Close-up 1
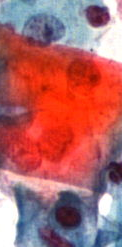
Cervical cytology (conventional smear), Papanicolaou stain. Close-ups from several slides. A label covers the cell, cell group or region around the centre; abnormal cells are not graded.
Screening result: normal, NILM
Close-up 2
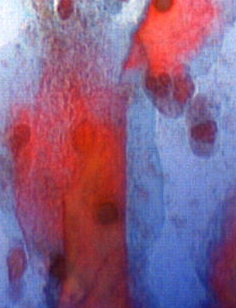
Screening result: not interpretable
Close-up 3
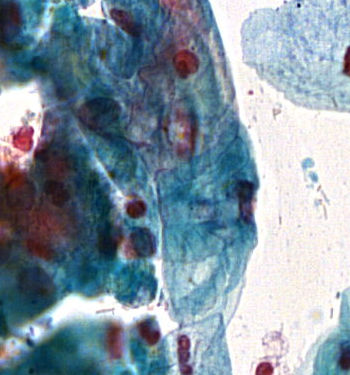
Screening result: normal, NILM